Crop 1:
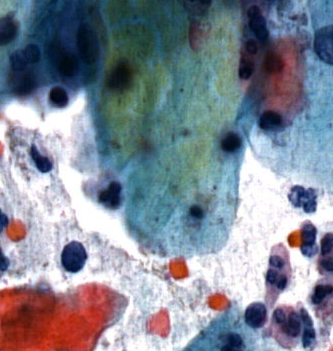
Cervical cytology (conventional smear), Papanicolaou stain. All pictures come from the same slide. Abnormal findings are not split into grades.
Screening result: abnormal cells (epithelial cell abnormality)
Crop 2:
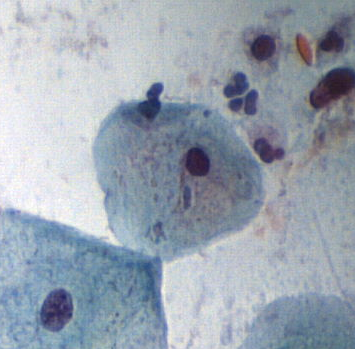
Screening result: normal, NILM
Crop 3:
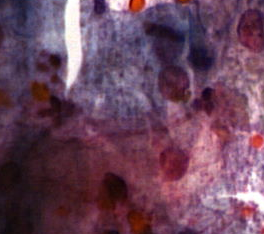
Screening result: normal, NILM
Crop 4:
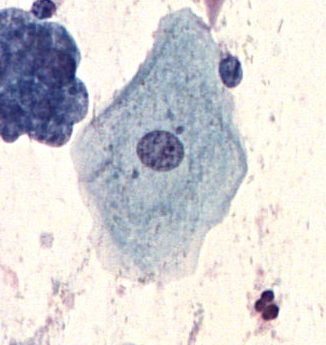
Screening result: normal, NILM
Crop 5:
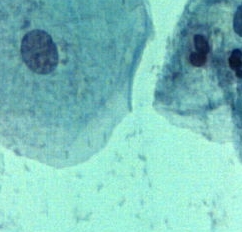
Screening result: normal, NILM
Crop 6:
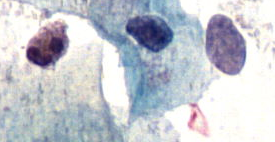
Screening result: abnormal cells (epithelial cell abnormality)